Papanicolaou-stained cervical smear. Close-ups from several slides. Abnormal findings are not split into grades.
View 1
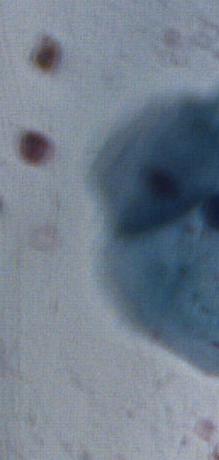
Screening result: not suitable for evaluation
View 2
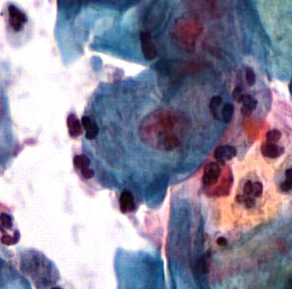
Screening result: abnormal cells (epithelial cell abnormality)